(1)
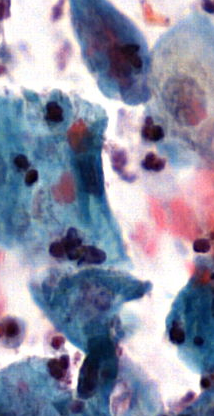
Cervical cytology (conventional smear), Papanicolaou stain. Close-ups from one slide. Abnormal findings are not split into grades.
{"screening_result": "normal cells (NILM)"}
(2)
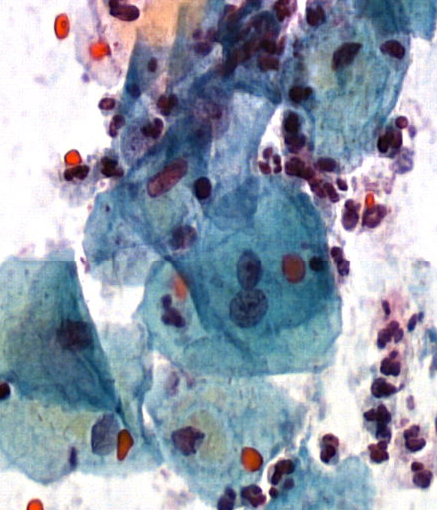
{"screening_result": "normal cells (NILM)"}
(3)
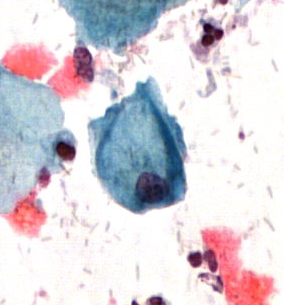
{"screening_result": "normal cells (NILM)"}
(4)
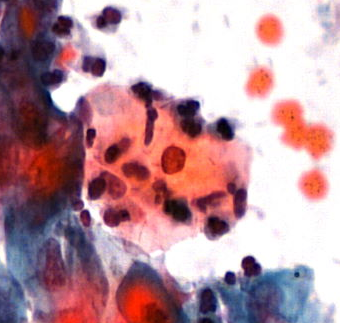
{"screening_result": "normal cells (NILM)"}
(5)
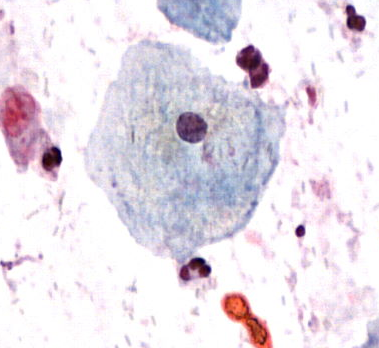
{"screening_result": "normal cells (NILM)"}